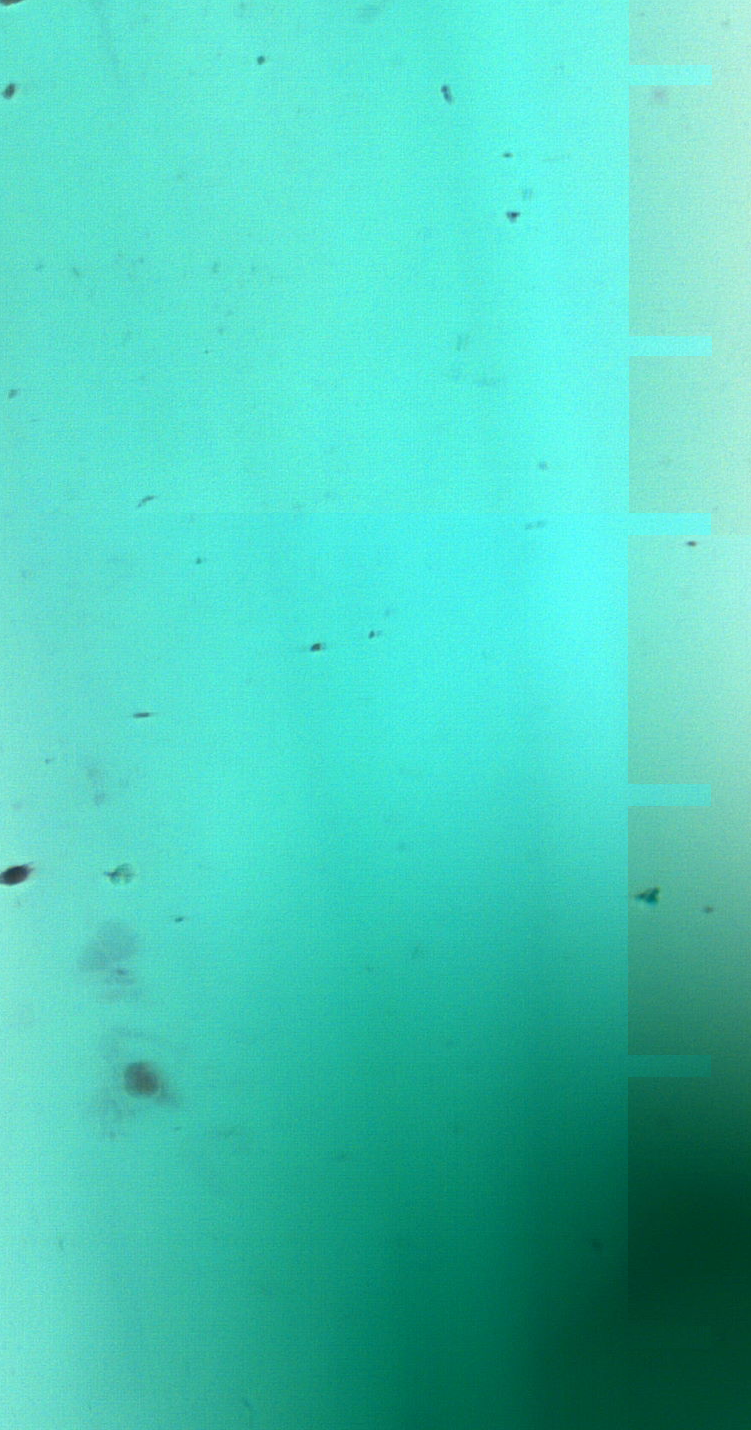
Cervical cytology (conventional smear), Papanicolaou stain.
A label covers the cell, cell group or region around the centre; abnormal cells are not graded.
Not interpretable.